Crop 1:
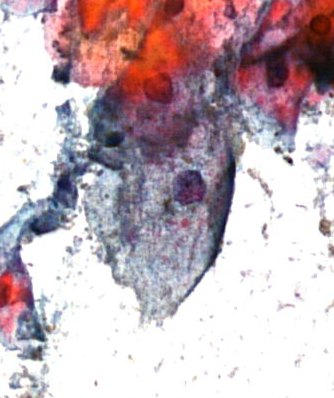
Digitized Pap smear, conventional preparation.
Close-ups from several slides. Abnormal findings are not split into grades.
Classified as no epithelial abnormality (NILM).
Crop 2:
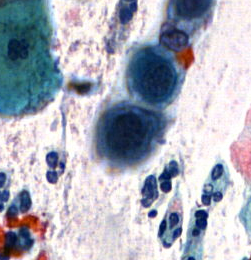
Abnormal cells (epithelial cell abnormality).
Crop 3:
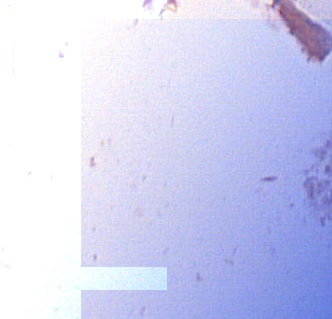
Classified as not interpretable.
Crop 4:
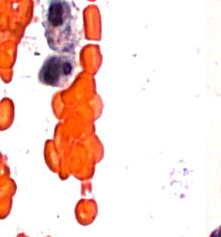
Read as not interpretable.
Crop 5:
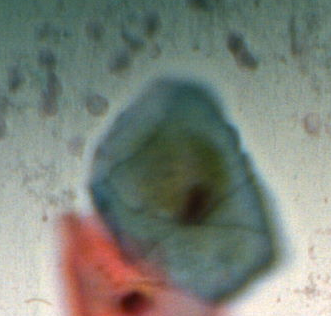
Seen here: not interpretable.